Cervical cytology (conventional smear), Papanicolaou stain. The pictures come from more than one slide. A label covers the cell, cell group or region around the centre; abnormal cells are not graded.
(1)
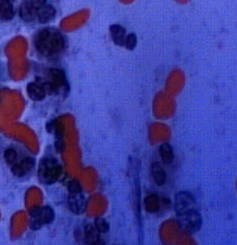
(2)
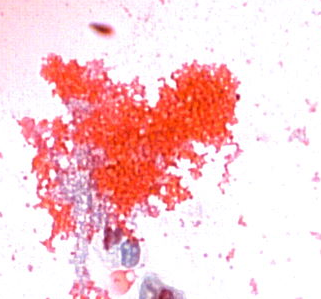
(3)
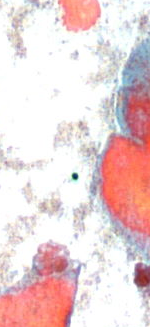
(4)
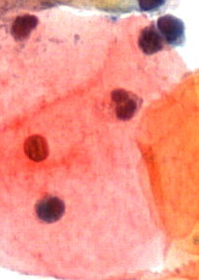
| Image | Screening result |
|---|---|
| 1 | unsuitable for assessment |
| 2 | unsuitable for assessment |
| 3 | unsuitable for assessment |
| 4 | normal, NILM |